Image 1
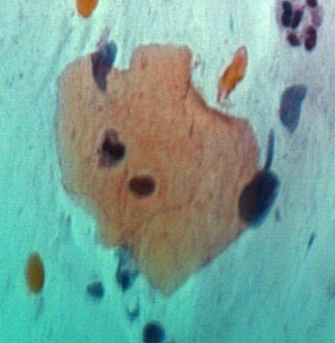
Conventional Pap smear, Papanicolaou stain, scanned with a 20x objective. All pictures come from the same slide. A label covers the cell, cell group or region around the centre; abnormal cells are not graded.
Normal cells (NILM).
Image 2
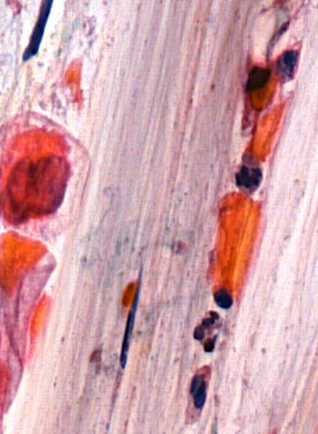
Epithelial cell abnormality.